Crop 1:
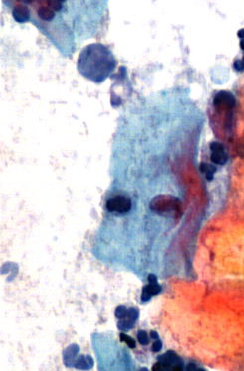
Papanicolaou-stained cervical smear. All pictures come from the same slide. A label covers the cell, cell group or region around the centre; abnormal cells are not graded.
Screening result: normal, NILM
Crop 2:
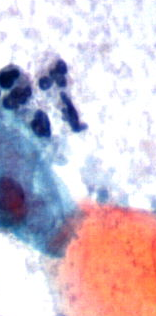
Screening result: unsuitable for assessment
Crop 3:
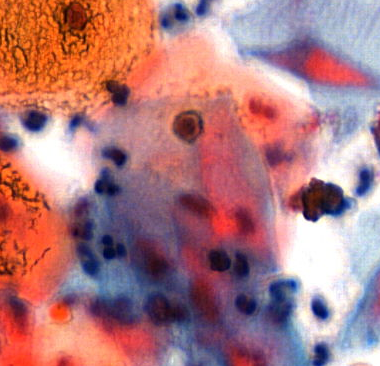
Screening result: unsuitable for assessment